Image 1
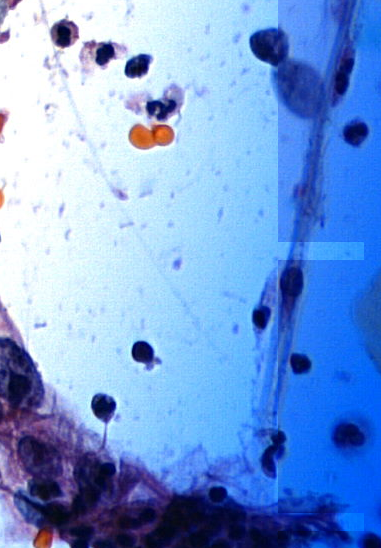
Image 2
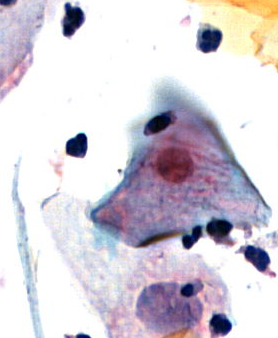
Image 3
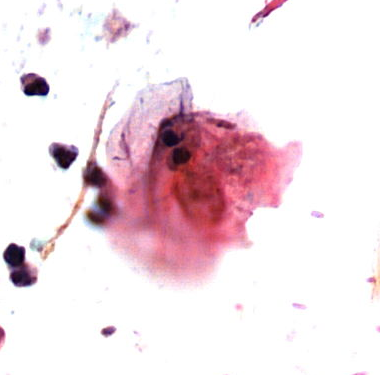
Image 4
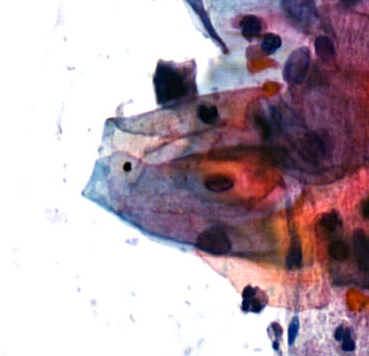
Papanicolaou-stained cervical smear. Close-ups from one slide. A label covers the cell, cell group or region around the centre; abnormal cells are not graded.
Image 1: abnormal epithelial cells
Image 2: normal cells (NILM)
Image 3: abnormal epithelial cells
Image 4: normal cells (NILM)